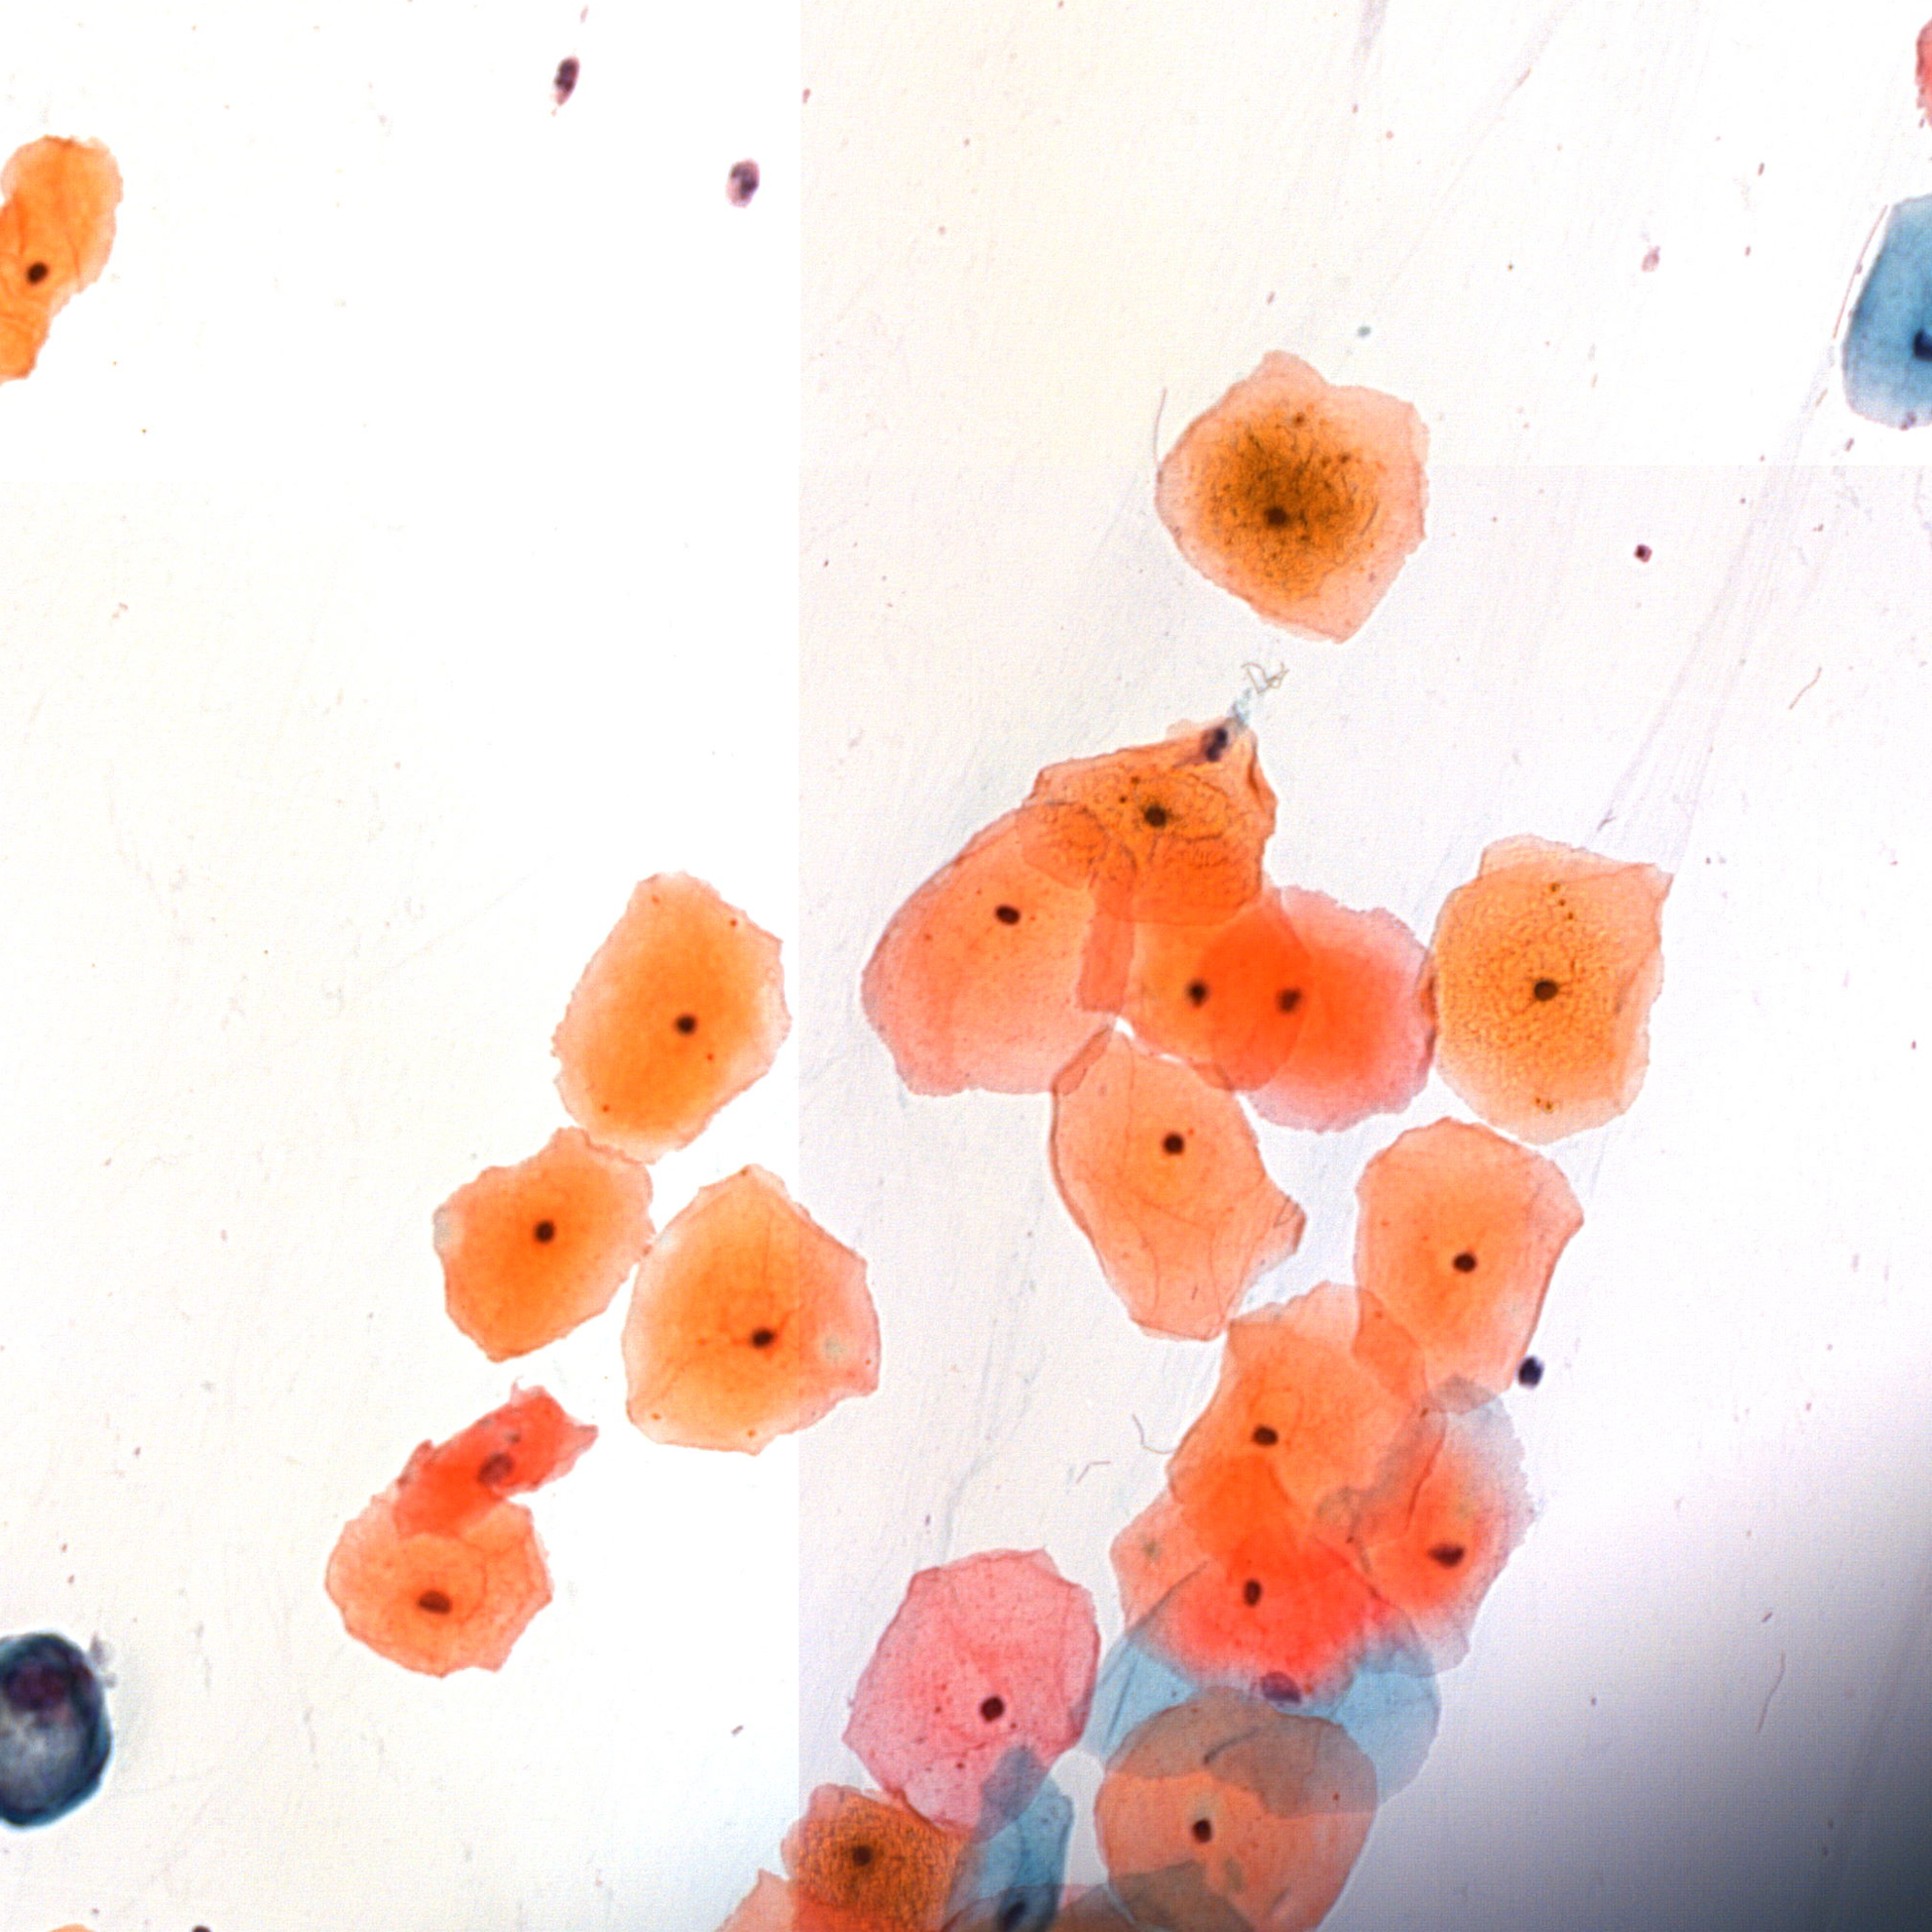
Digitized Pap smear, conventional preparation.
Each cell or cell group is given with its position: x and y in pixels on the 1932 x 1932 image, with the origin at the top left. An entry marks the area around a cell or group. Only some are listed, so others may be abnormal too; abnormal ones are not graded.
1. Normal cells (NILM): x=57, y=266
2. Normal cells (NILM): x=1891, y=317
3. Normal cells (NILM): x=1295, y=499
4. Normal cells (NILM): x=673, y=1000
5. Normal cells (NILM): x=535, y=1261
6. Normal cells (NILM): x=759, y=1317
7. Normal cells (NILM): x=444, y=1563